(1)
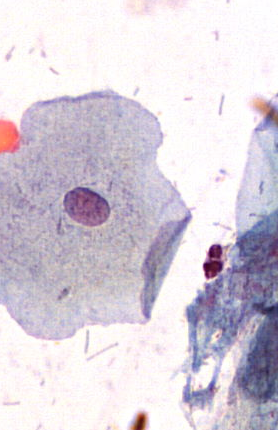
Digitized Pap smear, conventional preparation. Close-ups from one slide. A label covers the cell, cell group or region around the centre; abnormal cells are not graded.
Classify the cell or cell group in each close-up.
Read as normal cells (NILM).
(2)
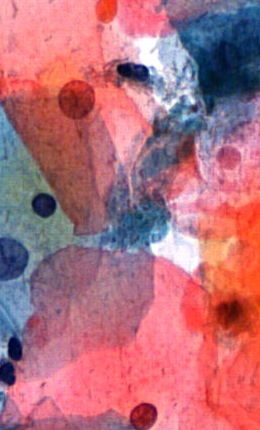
Normal cells (NILM).
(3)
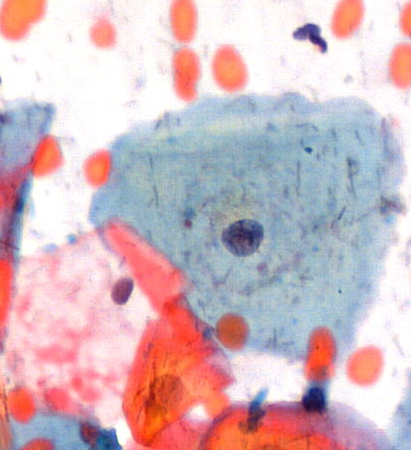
Read as normal cells (NILM).
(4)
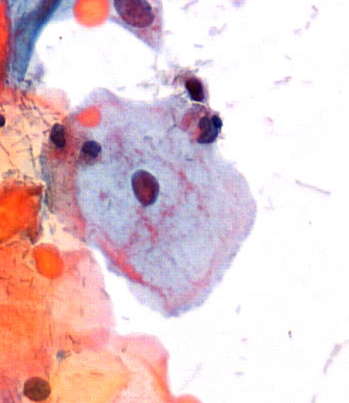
Normal cells (NILM).